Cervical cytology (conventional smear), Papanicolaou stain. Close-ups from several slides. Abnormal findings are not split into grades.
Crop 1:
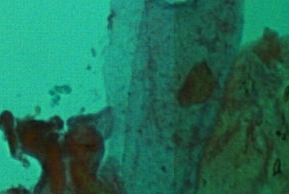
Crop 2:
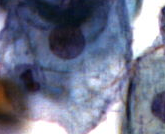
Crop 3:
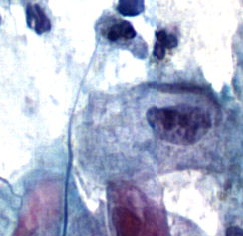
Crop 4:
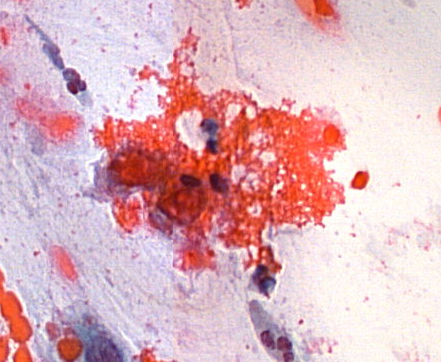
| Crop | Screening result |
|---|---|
| 1 | unsuitable for assessment |
| 2 | unsuitable for assessment |
| 3 | epithelial cell abnormality |
| 4 | unsuitable for assessment |